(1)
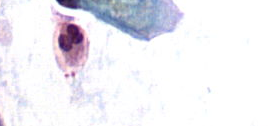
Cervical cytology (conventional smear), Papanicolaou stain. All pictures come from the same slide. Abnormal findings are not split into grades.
Not suitable for evaluation.
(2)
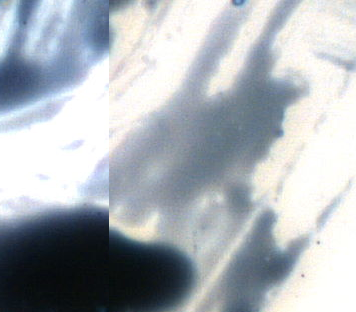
Interpretation: not suitable for evaluation.
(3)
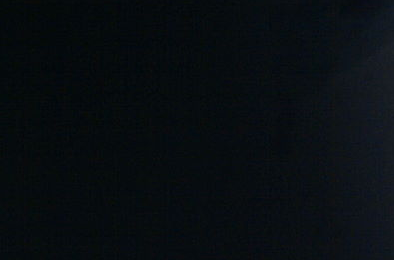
Not suitable for evaluation.
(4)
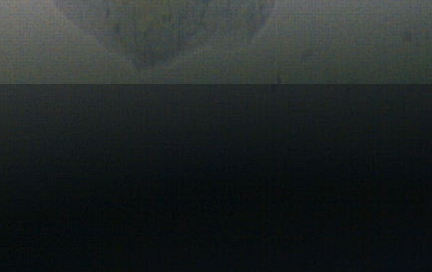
Not suitable for evaluation.
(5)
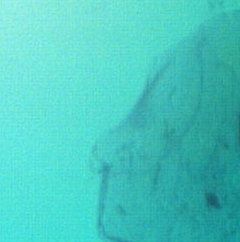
Classified as not suitable for evaluation.
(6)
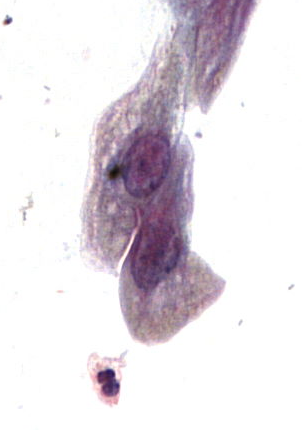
Interpretation: abnormal cells (epithelial cell abnormality).
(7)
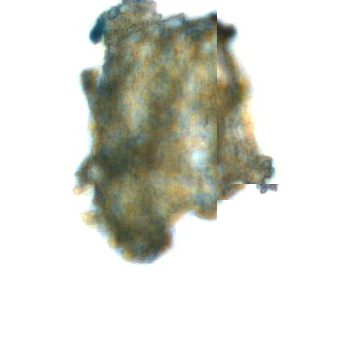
Seen here: not suitable for evaluation.
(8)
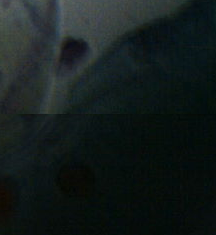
Seen here: not suitable for evaluation.